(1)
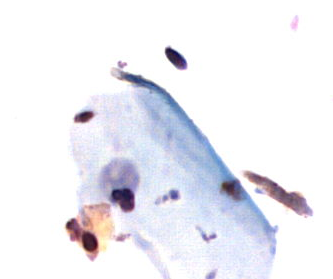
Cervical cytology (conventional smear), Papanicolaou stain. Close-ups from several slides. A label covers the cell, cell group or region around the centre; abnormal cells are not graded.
Classified as normal, NILM.
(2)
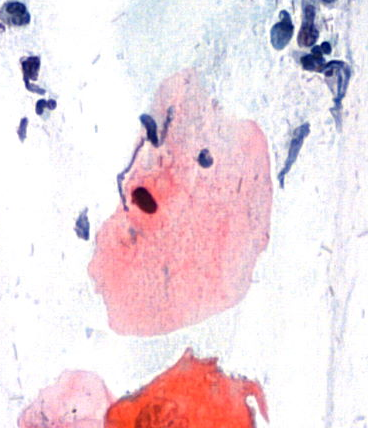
Read as normal, NILM.
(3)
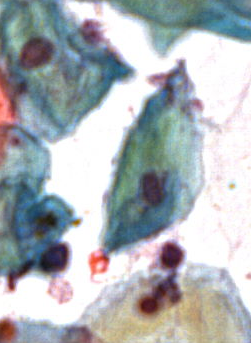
Read as normal, NILM.
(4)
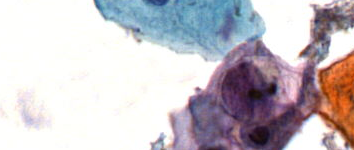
Read as epithelial cell abnormality.
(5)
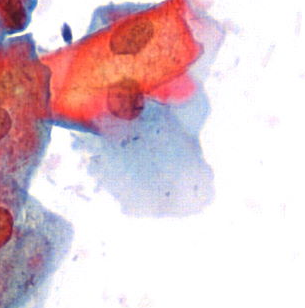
Normal, NILM.